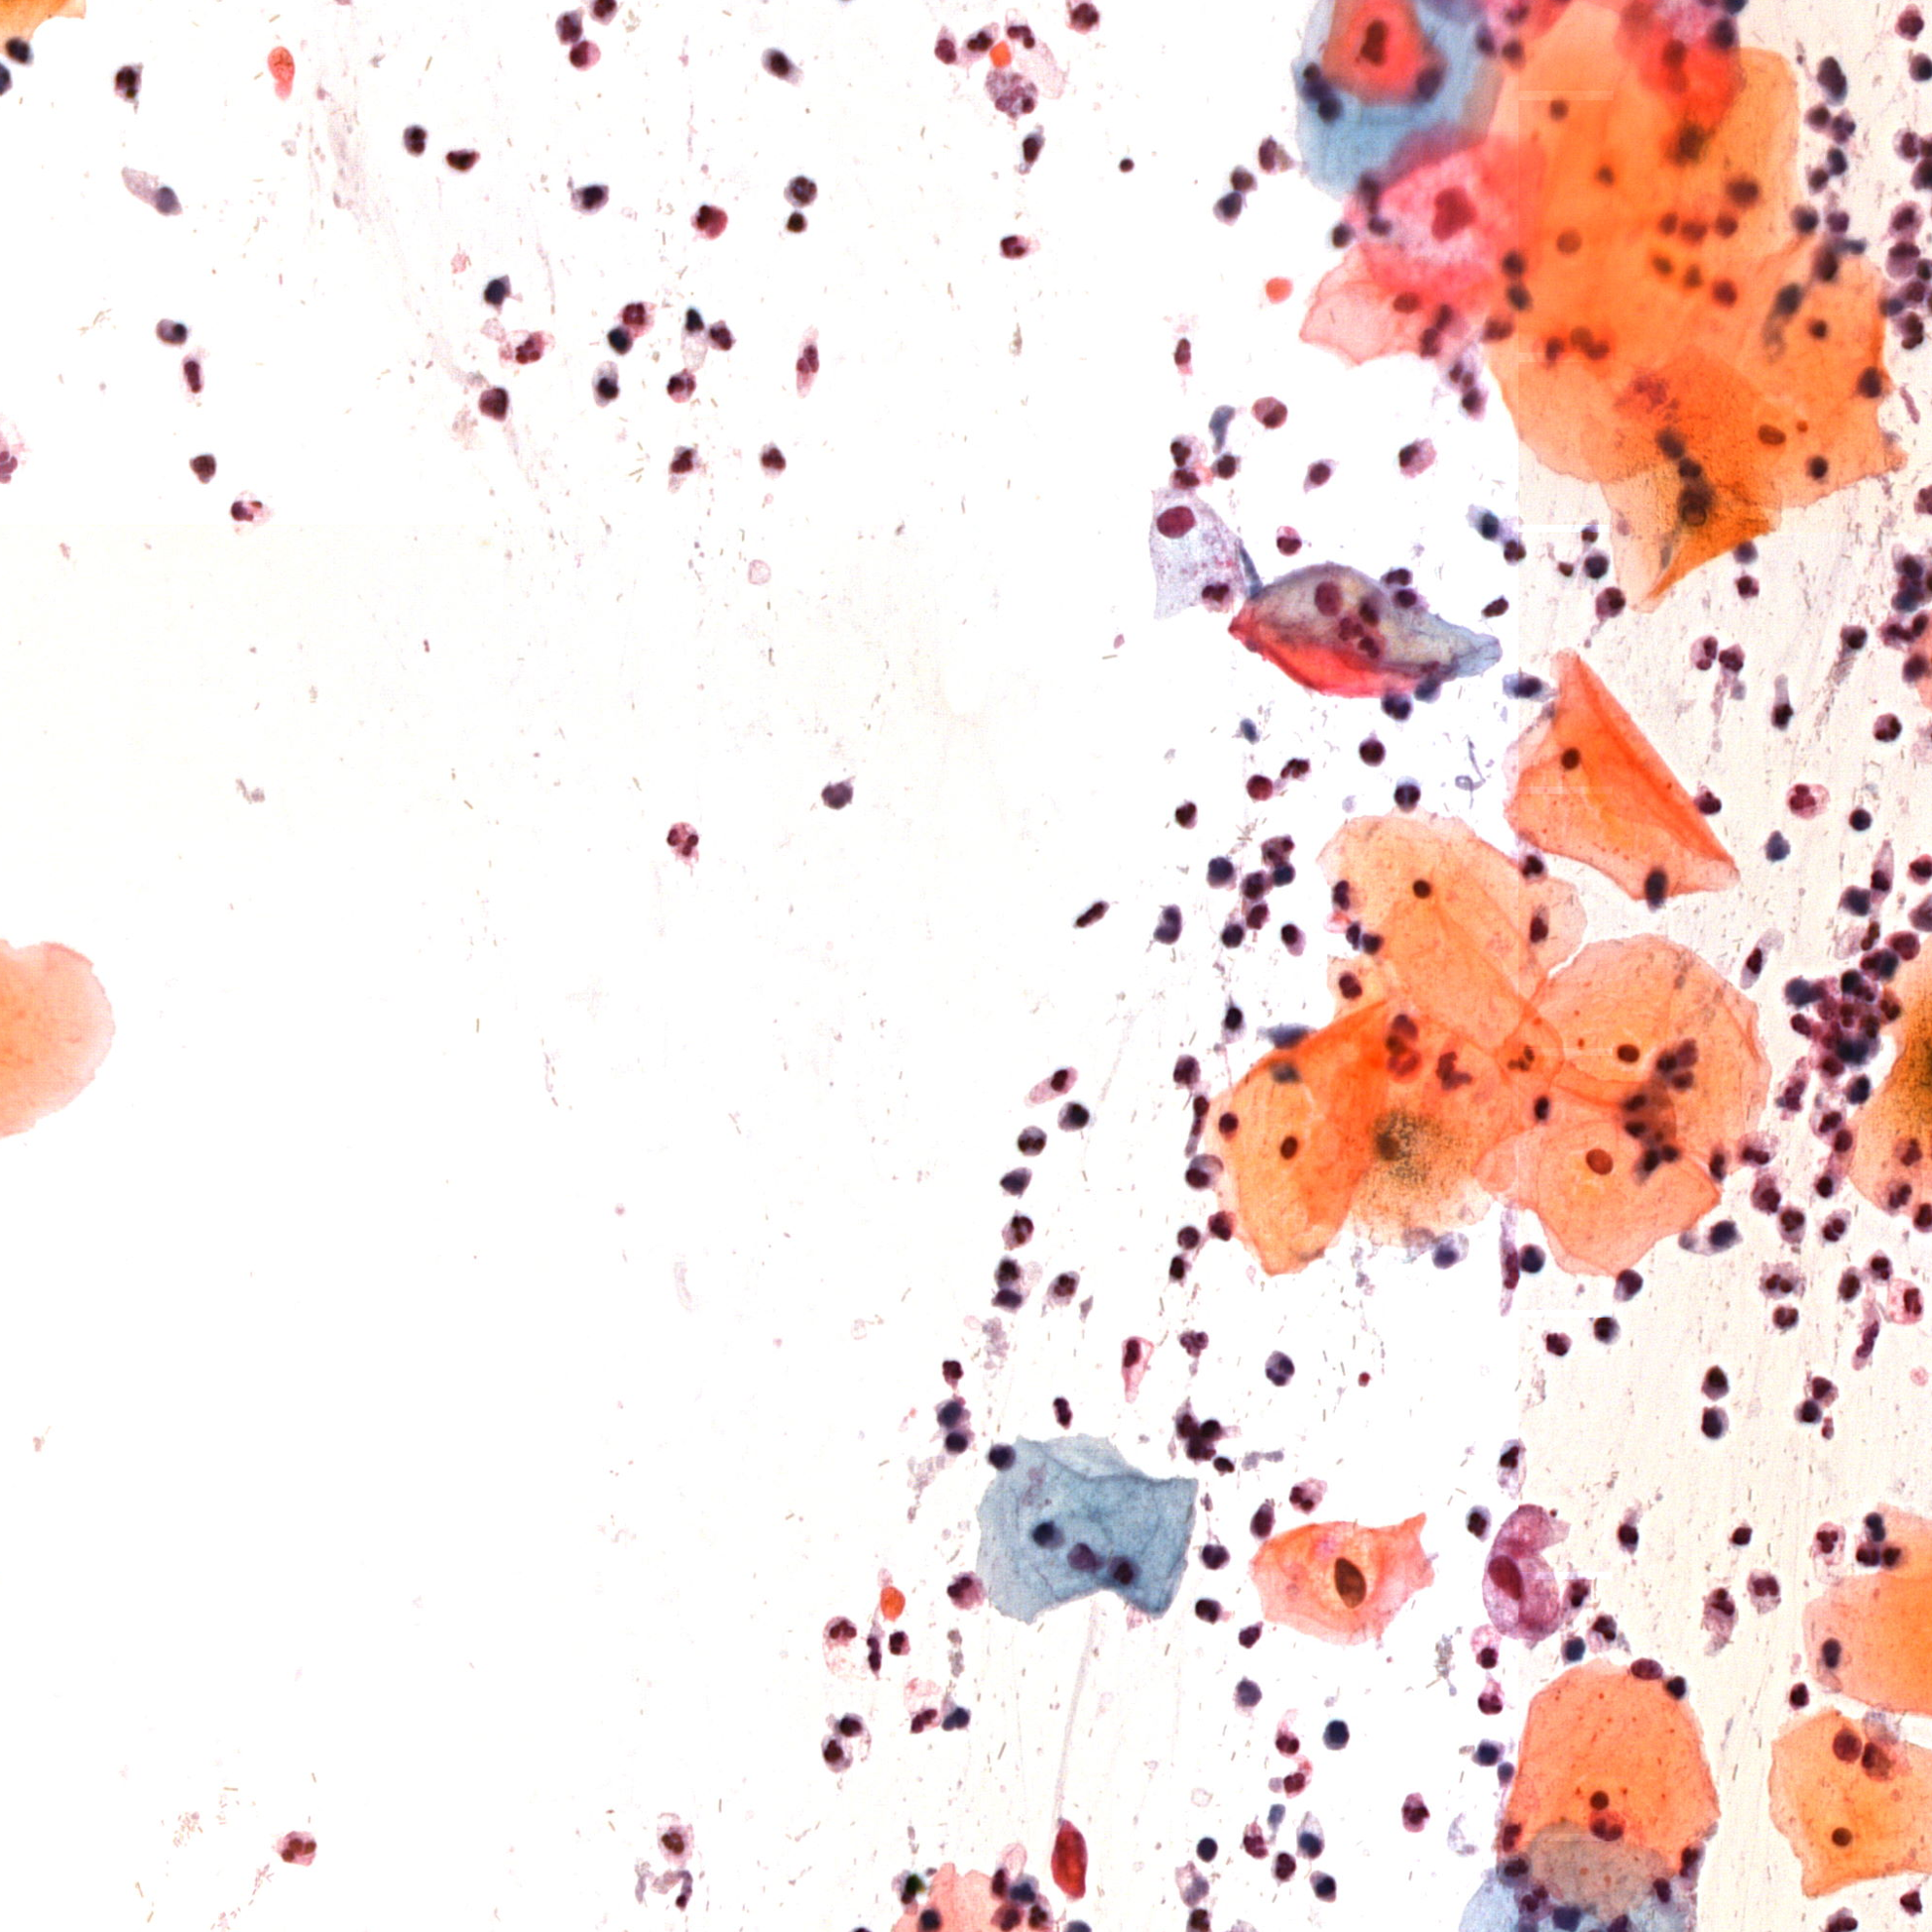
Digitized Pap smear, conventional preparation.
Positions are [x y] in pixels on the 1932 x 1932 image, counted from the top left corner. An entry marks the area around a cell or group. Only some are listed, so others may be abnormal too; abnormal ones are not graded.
- [1411 189]: normal, NILM
- [1435 330]: normal, NILM
- [1363 638]: normal, NILM
- [1612 786]: normal, NILM
- [1091 1523]: normal, NILM
- [1546 1571]: epithelial cell abnormality
- [1340 1579]: epithelial cell abnormality
- [1872 1609]: normal, NILM
- [1612 1751]: normal, NILM
- [1851 1801]: normal, NILM